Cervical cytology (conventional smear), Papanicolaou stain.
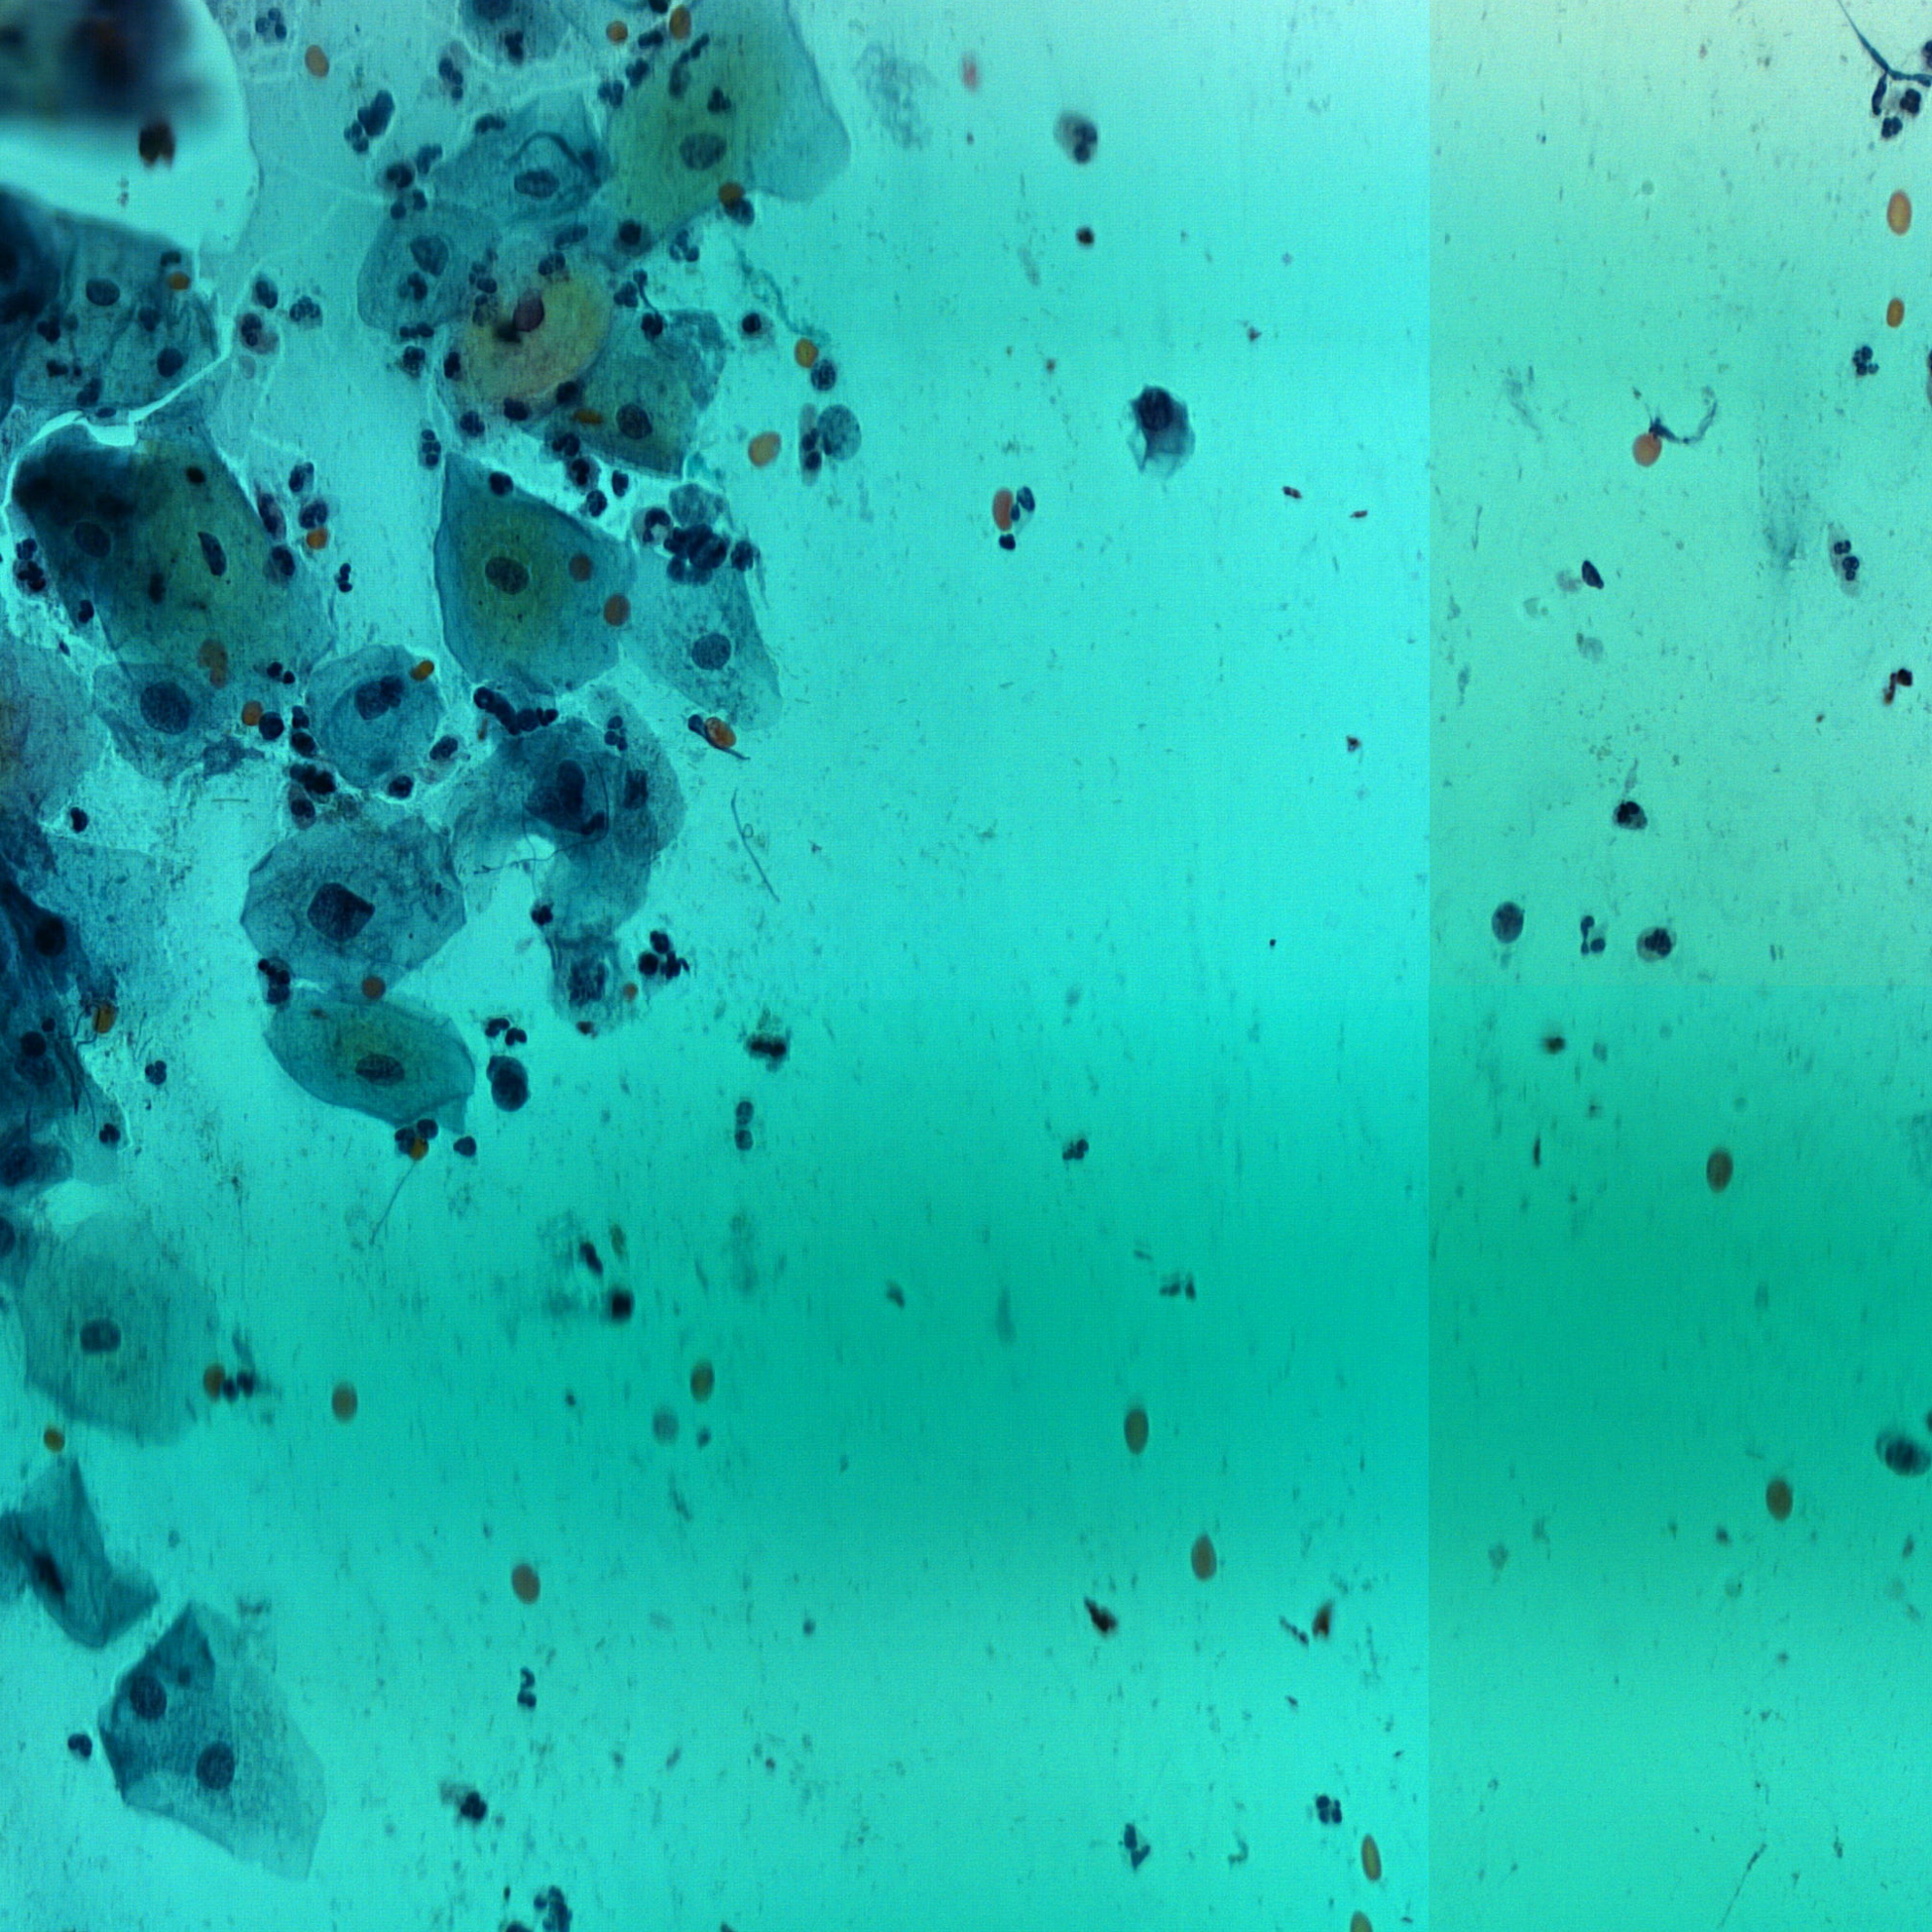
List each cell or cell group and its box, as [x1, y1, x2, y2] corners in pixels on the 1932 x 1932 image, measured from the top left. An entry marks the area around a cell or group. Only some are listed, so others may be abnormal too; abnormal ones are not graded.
- [512, 667, 756, 903]: abnormal epithelial cells
- [406, 692, 657, 918]: abnormal epithelial cells
- [445, 864, 772, 1093]: abnormal epithelial cells
- [354, 960, 639, 1211]: abnormal epithelial cells